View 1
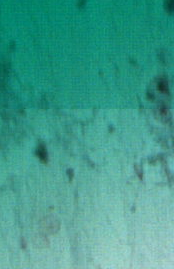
Cervical cytology (conventional smear), Papanicolaou stain.
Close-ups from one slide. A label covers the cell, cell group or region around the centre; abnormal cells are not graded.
Interpretation: not interpretable.
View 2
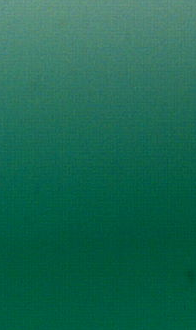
Interpretation: not interpretable.
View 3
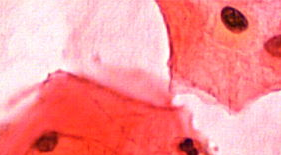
Classified as not interpretable.
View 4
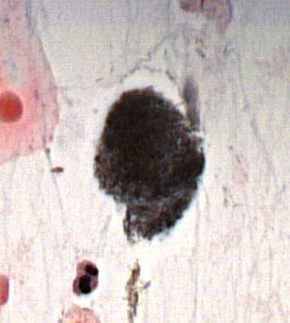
Classified as not interpretable.